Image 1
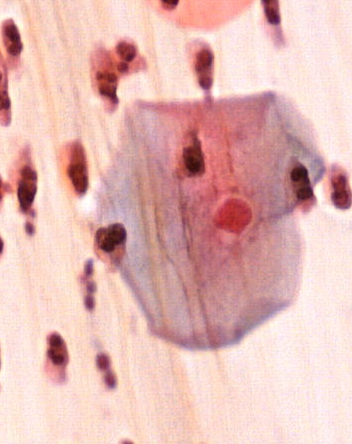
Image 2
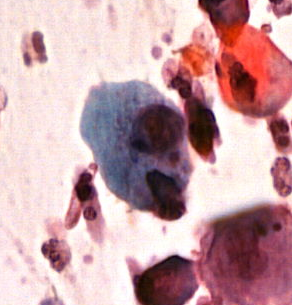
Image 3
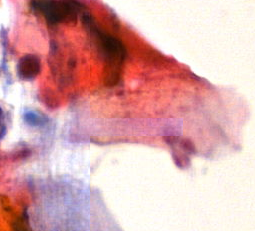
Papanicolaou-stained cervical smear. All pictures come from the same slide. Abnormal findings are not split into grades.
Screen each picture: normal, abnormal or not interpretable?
Image 1: normal cells (NILM)
Image 2: abnormal epithelial cells
Image 3: unsuitable for assessment